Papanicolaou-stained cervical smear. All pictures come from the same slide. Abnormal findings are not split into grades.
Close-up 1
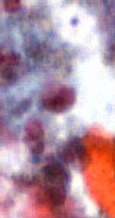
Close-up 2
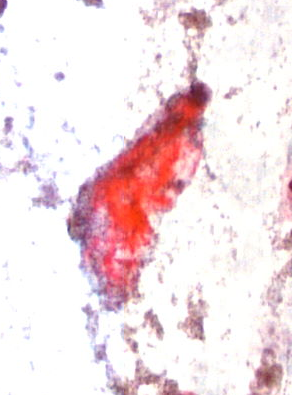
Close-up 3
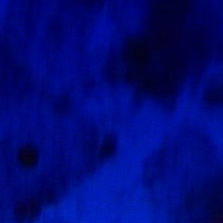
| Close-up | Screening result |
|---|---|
| 1 | unsuitable for assessment |
| 2 | unsuitable for assessment |
| 3 | unsuitable for assessment |